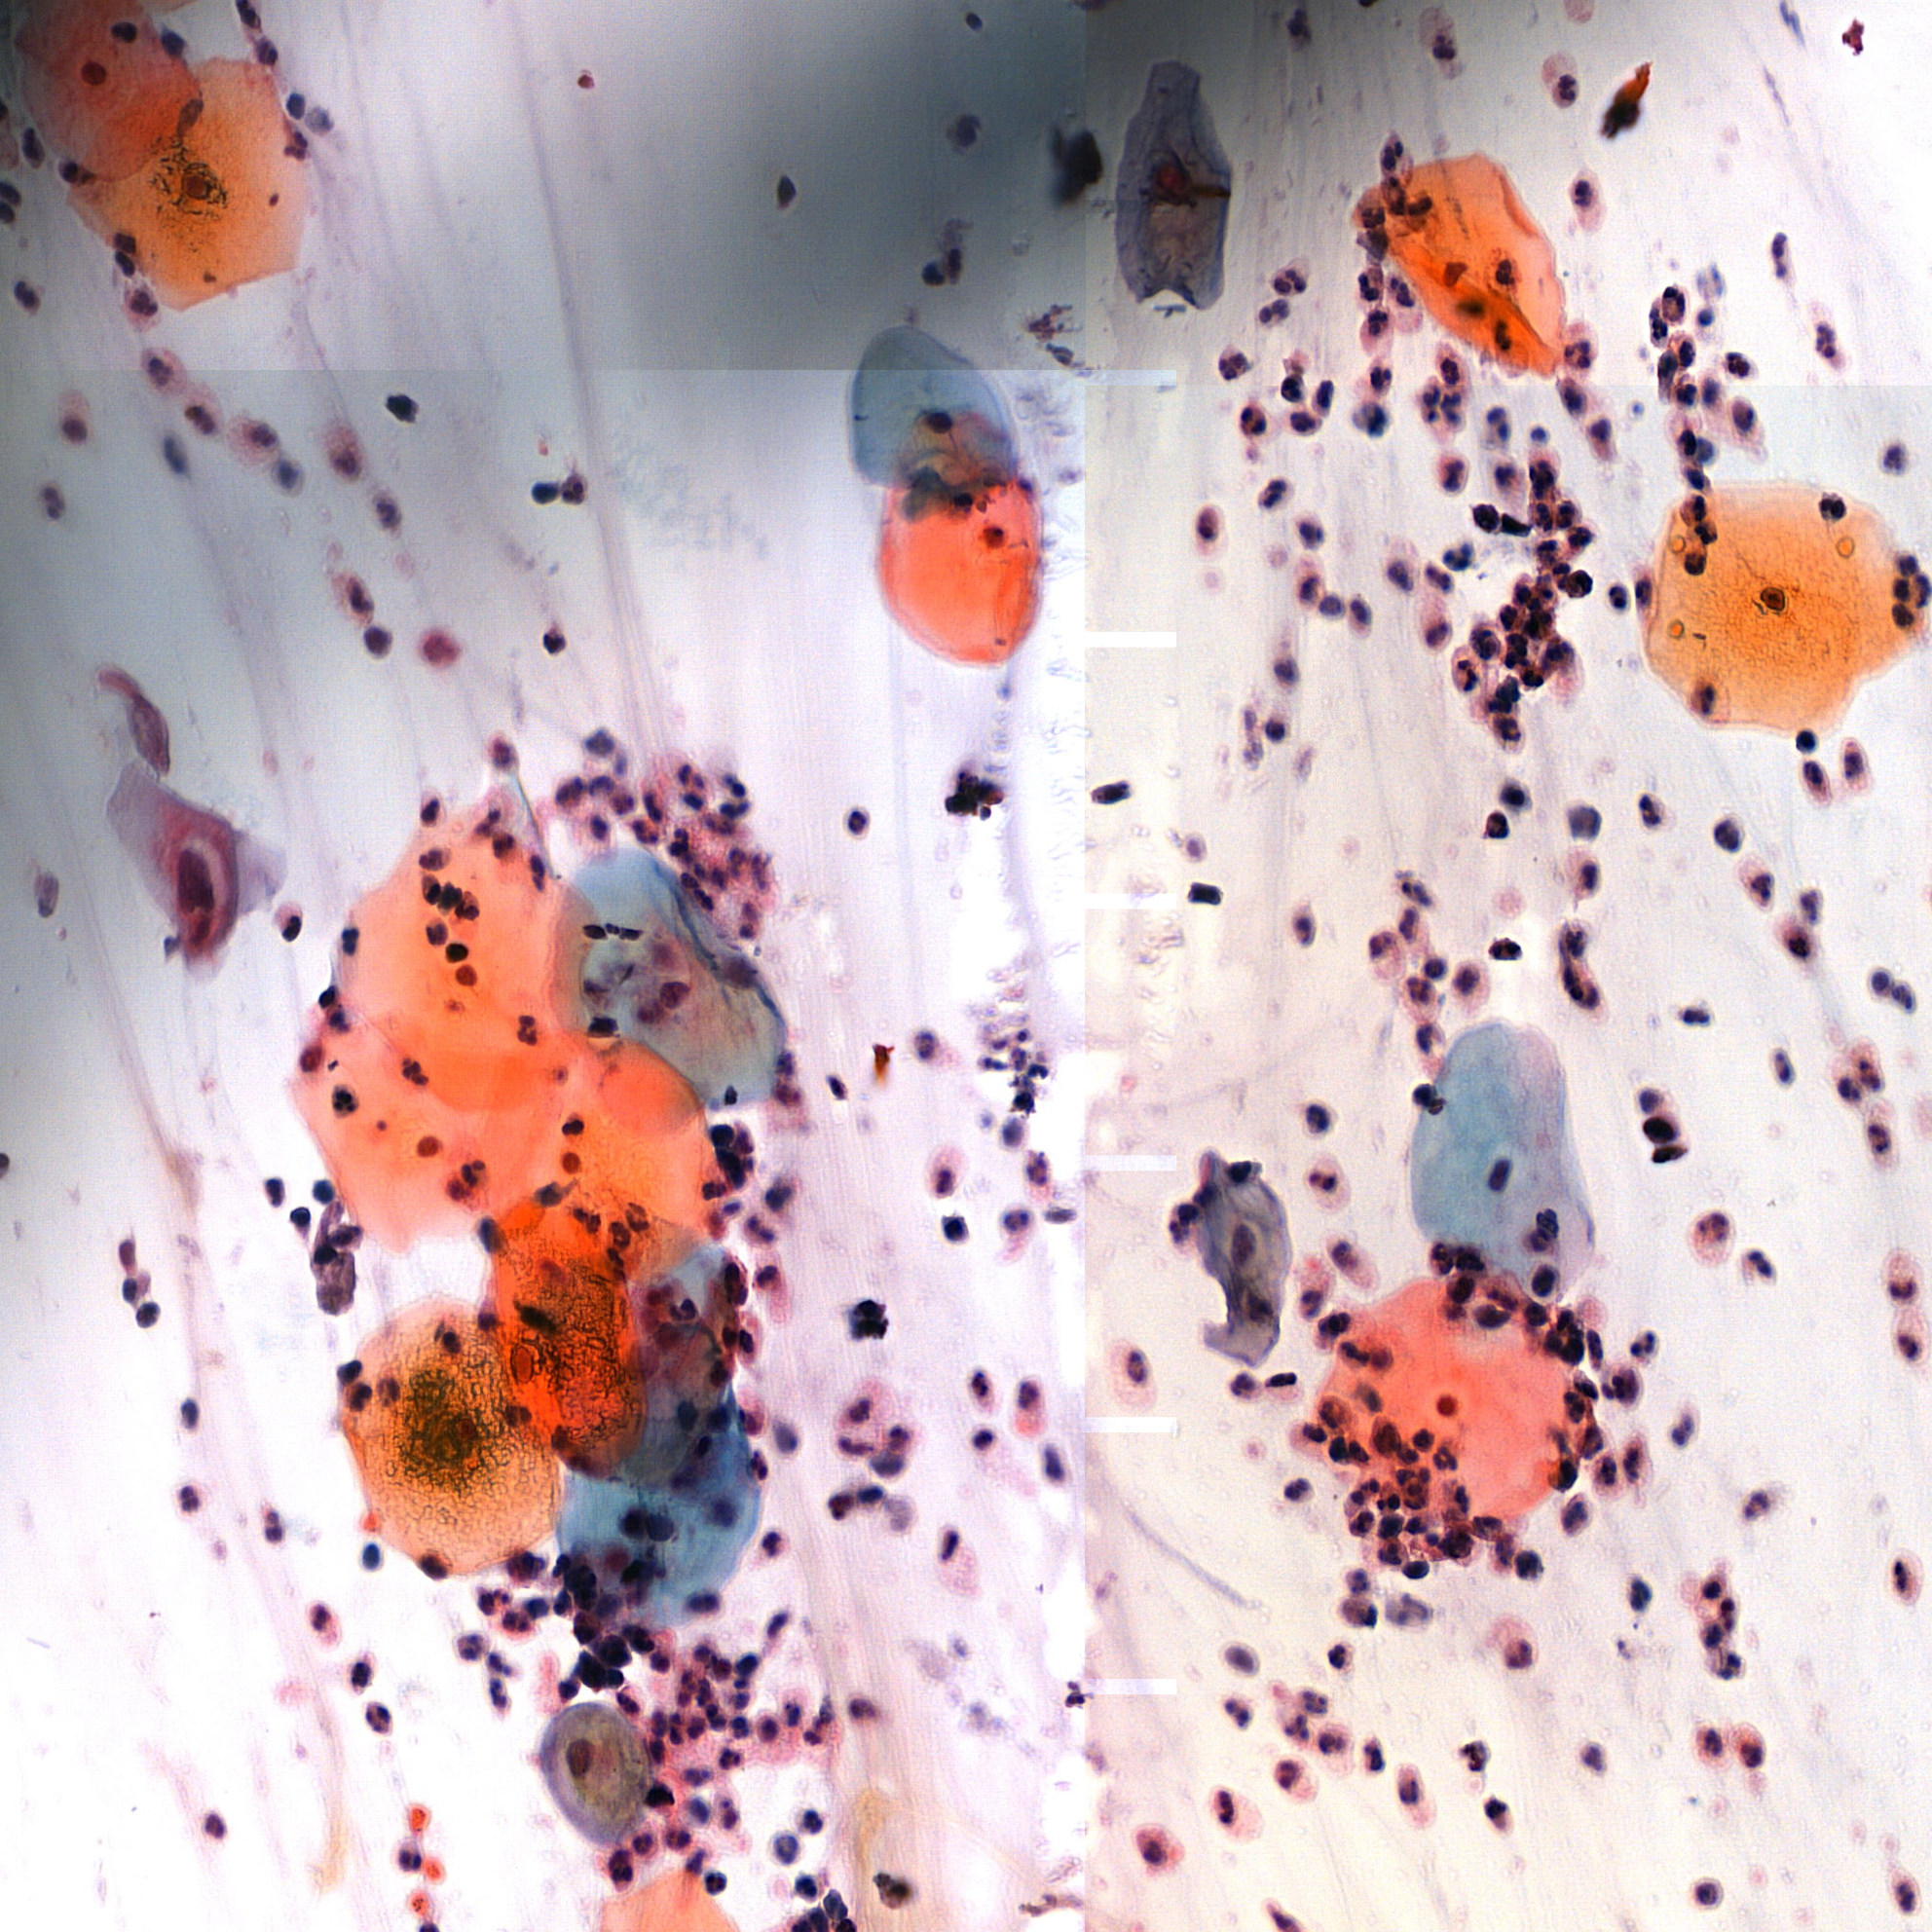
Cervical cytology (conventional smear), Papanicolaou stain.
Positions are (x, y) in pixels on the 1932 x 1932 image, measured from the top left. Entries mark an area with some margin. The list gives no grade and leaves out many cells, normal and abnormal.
1. Normal cells (NILM): (191, 182)
2. Normal cells (NILM): (1484, 273)
3. Normal cells (NILM): (961, 562)
4. Normal cells (NILM): (1738, 628)
5. Epithelial cell abnormality: (218, 889)
6. Normal cells (NILM): (1479, 1133)
7. Normal cells (NILM): (638, 1785)